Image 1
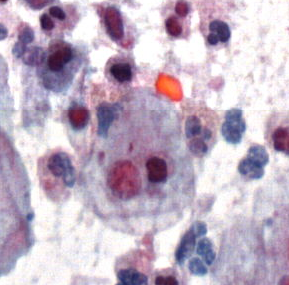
Cervical cytology (conventional smear), Papanicolaou stain.
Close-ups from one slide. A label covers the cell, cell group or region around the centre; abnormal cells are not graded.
Screening result: normal cells (NILM)
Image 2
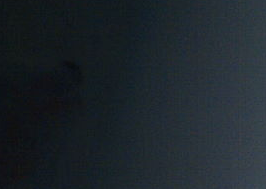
Screening result: not suitable for evaluation
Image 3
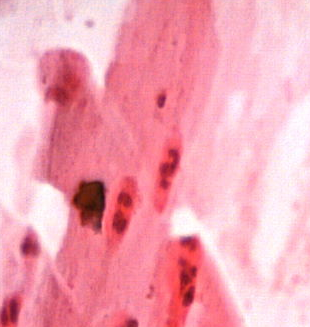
Screening result: not suitable for evaluation
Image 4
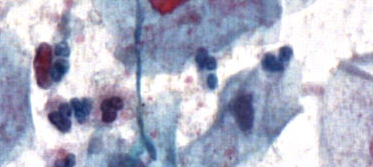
Screening result: not suitable for evaluation
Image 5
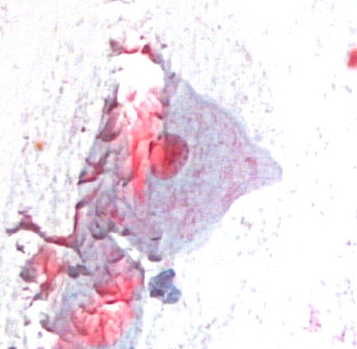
Screening result: not suitable for evaluation
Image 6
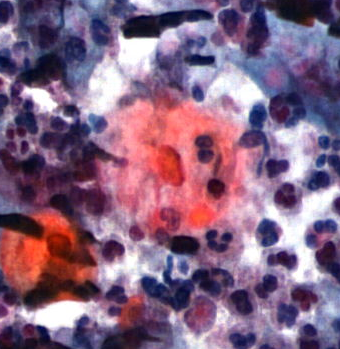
Screening result: abnormal epithelial cells
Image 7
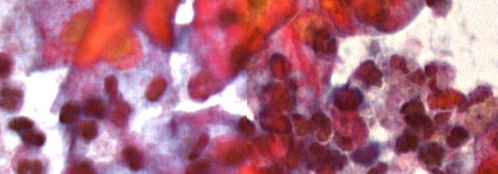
Screening result: not suitable for evaluation
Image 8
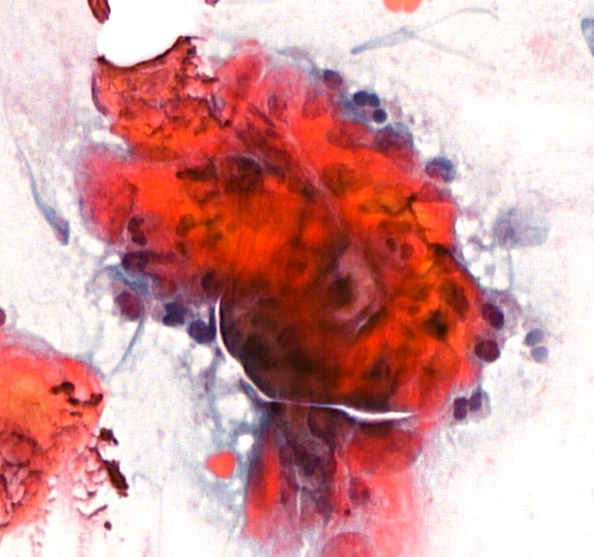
Screening result: abnormal epithelial cells